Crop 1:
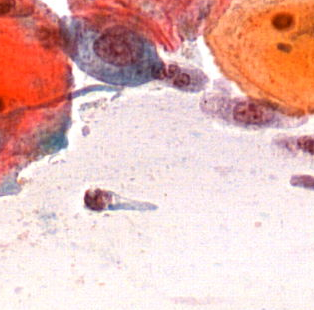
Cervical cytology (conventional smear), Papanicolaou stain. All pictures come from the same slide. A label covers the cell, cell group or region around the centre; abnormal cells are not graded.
Classified as abnormal cells (epithelial cell abnormality).
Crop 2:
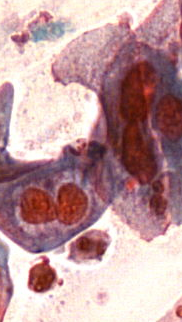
Interpretation: abnormal cells (epithelial cell abnormality).
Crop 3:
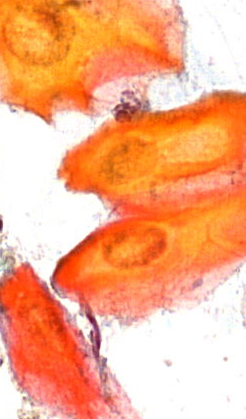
Seen here: abnormal cells (epithelial cell abnormality).
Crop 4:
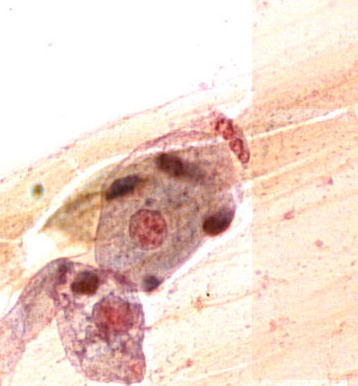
Seen here: abnormal cells (epithelial cell abnormality).
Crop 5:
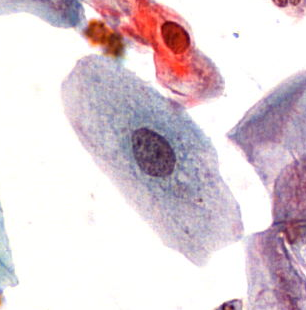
Seen here: abnormal cells (epithelial cell abnormality).
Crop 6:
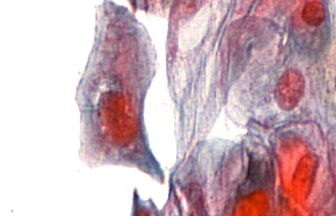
Seen here: abnormal cells (epithelial cell abnormality).